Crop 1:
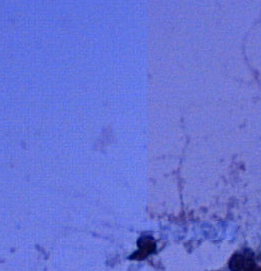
Papanicolaou-stained cervical smear.
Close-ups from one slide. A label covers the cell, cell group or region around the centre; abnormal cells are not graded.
{"screening_result": "not interpretable"}
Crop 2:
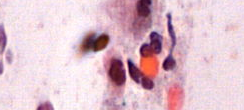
{"screening_result": "not interpretable"}
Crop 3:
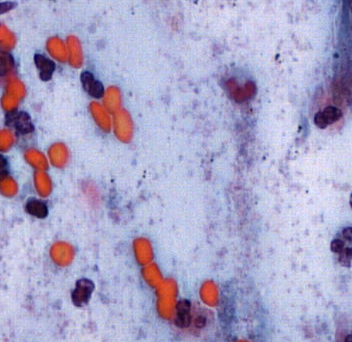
{"screening_result": "not interpretable"}
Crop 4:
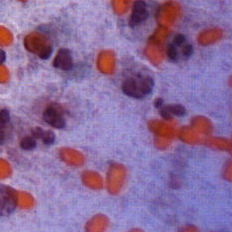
{"screening_result": "not interpretable"}
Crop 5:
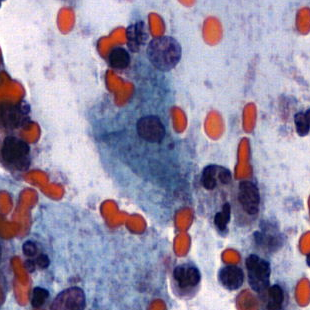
{"screening_result": "normal cells (NILM)"}